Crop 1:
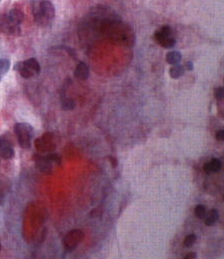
Digitized Pap smear, conventional preparation.
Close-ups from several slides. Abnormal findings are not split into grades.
Screening result: not suitable for evaluation
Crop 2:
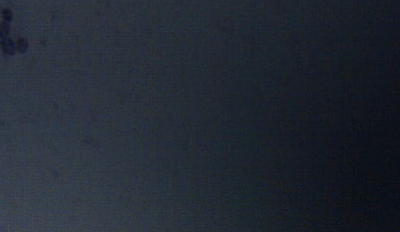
Screening result: not suitable for evaluation